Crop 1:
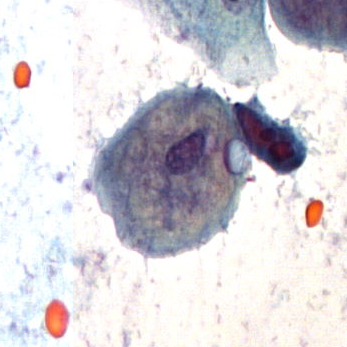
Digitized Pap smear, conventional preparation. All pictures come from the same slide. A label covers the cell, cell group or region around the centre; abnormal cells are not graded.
Classified as normal, NILM.
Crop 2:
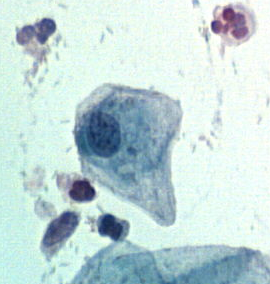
Abnormal cells (epithelial cell abnormality).
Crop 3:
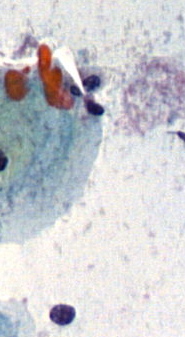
Read as normal, NILM.
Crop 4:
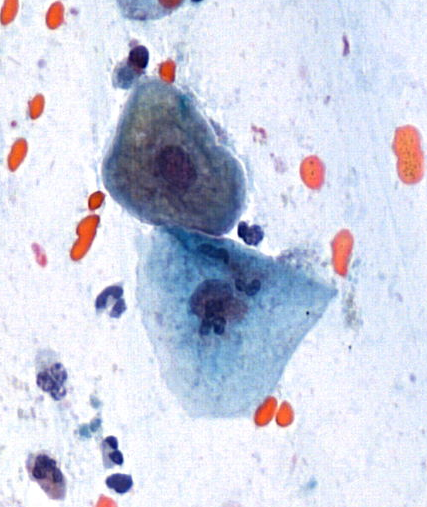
Read as normal, NILM.
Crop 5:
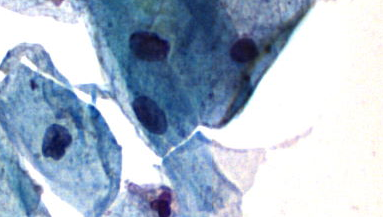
Abnormal cells (epithelial cell abnormality).